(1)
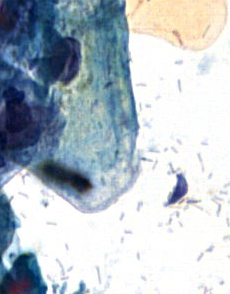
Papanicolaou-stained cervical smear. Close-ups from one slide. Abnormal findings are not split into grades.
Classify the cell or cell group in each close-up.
Seen here: epithelial cell abnormality.
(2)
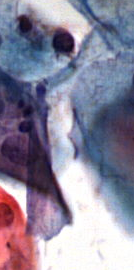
Read as unsuitable for assessment.
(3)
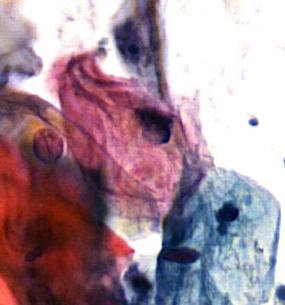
Read as unsuitable for assessment.
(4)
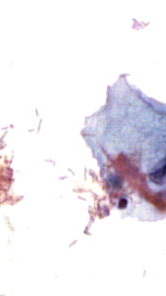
Seen here: unsuitable for assessment.
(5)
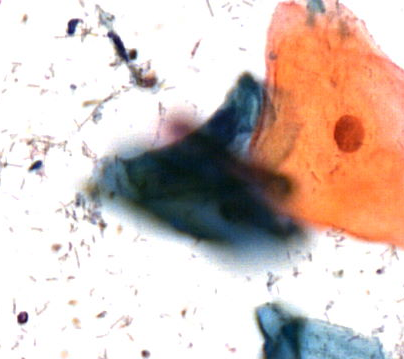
Classified as unsuitable for assessment.